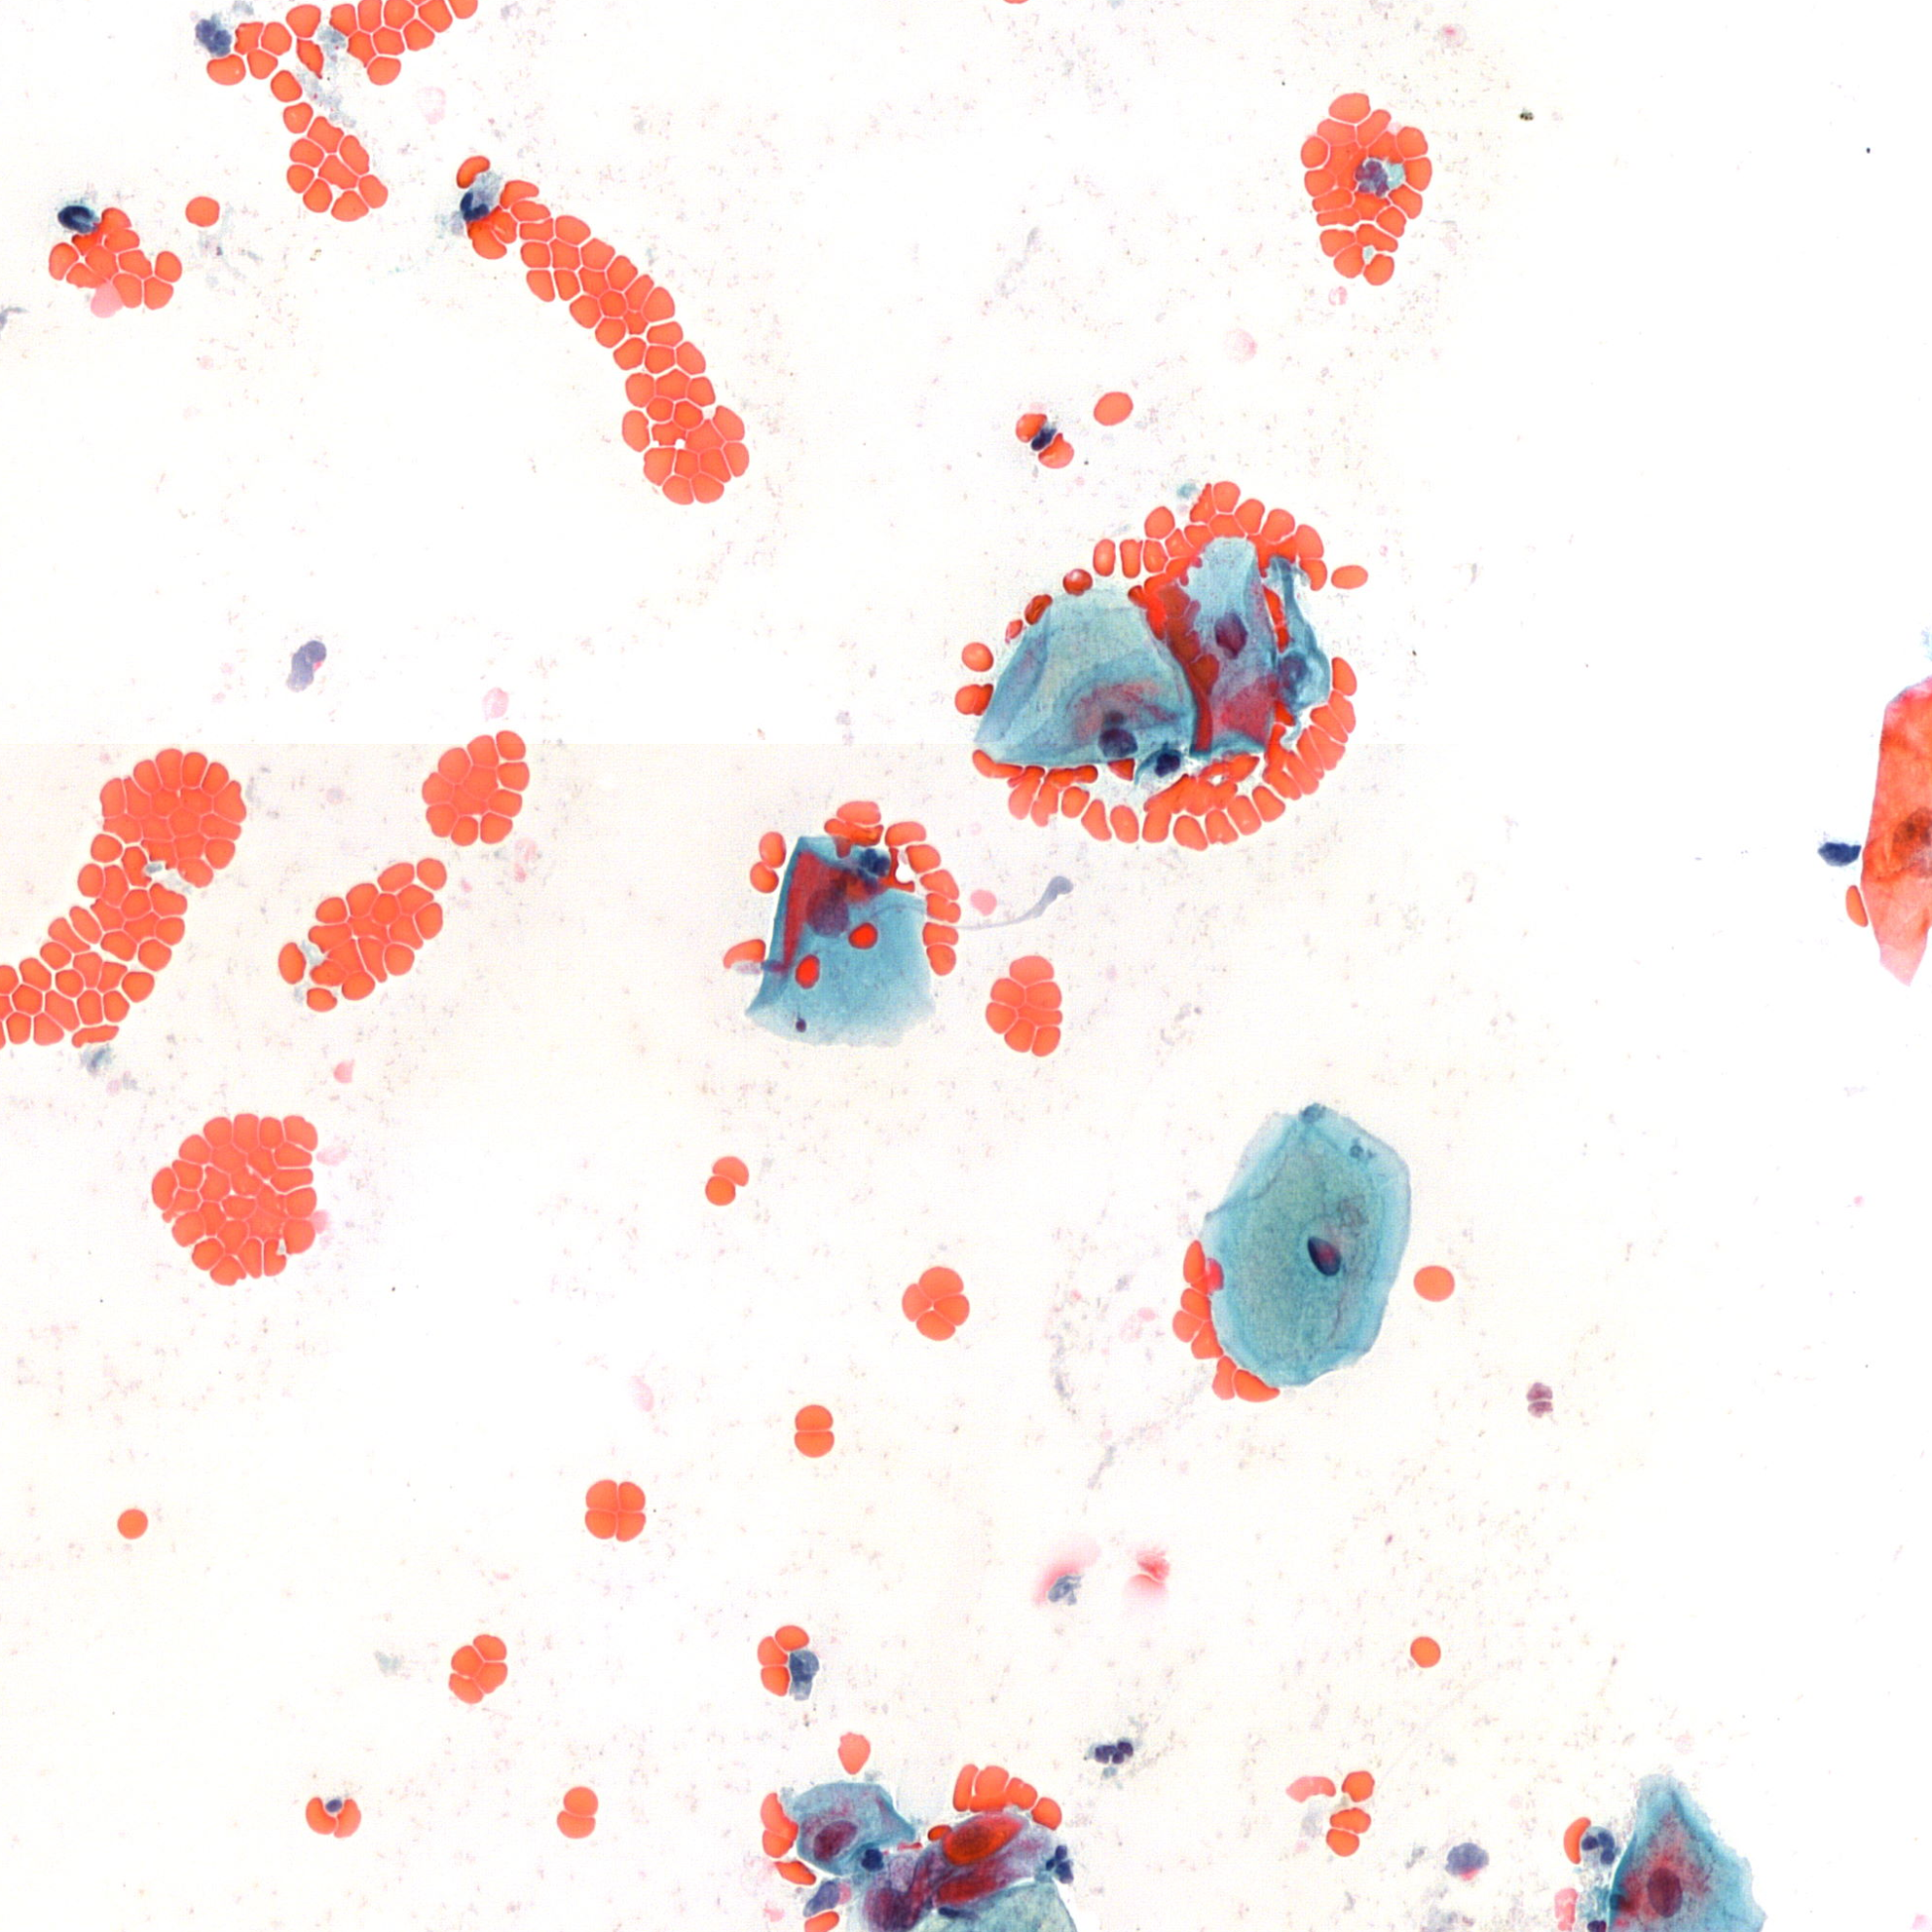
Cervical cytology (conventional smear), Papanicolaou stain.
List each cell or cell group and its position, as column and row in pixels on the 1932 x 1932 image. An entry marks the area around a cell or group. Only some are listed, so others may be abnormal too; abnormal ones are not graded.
- column 845, row 991: no epithelial abnormality (NILM)
- column 1295, row 1246: no epithelial abnormality (NILM)
- column 1673, row 1855: no epithelial abnormality (NILM)
- column 958, row 1881: epithelial cell abnormality